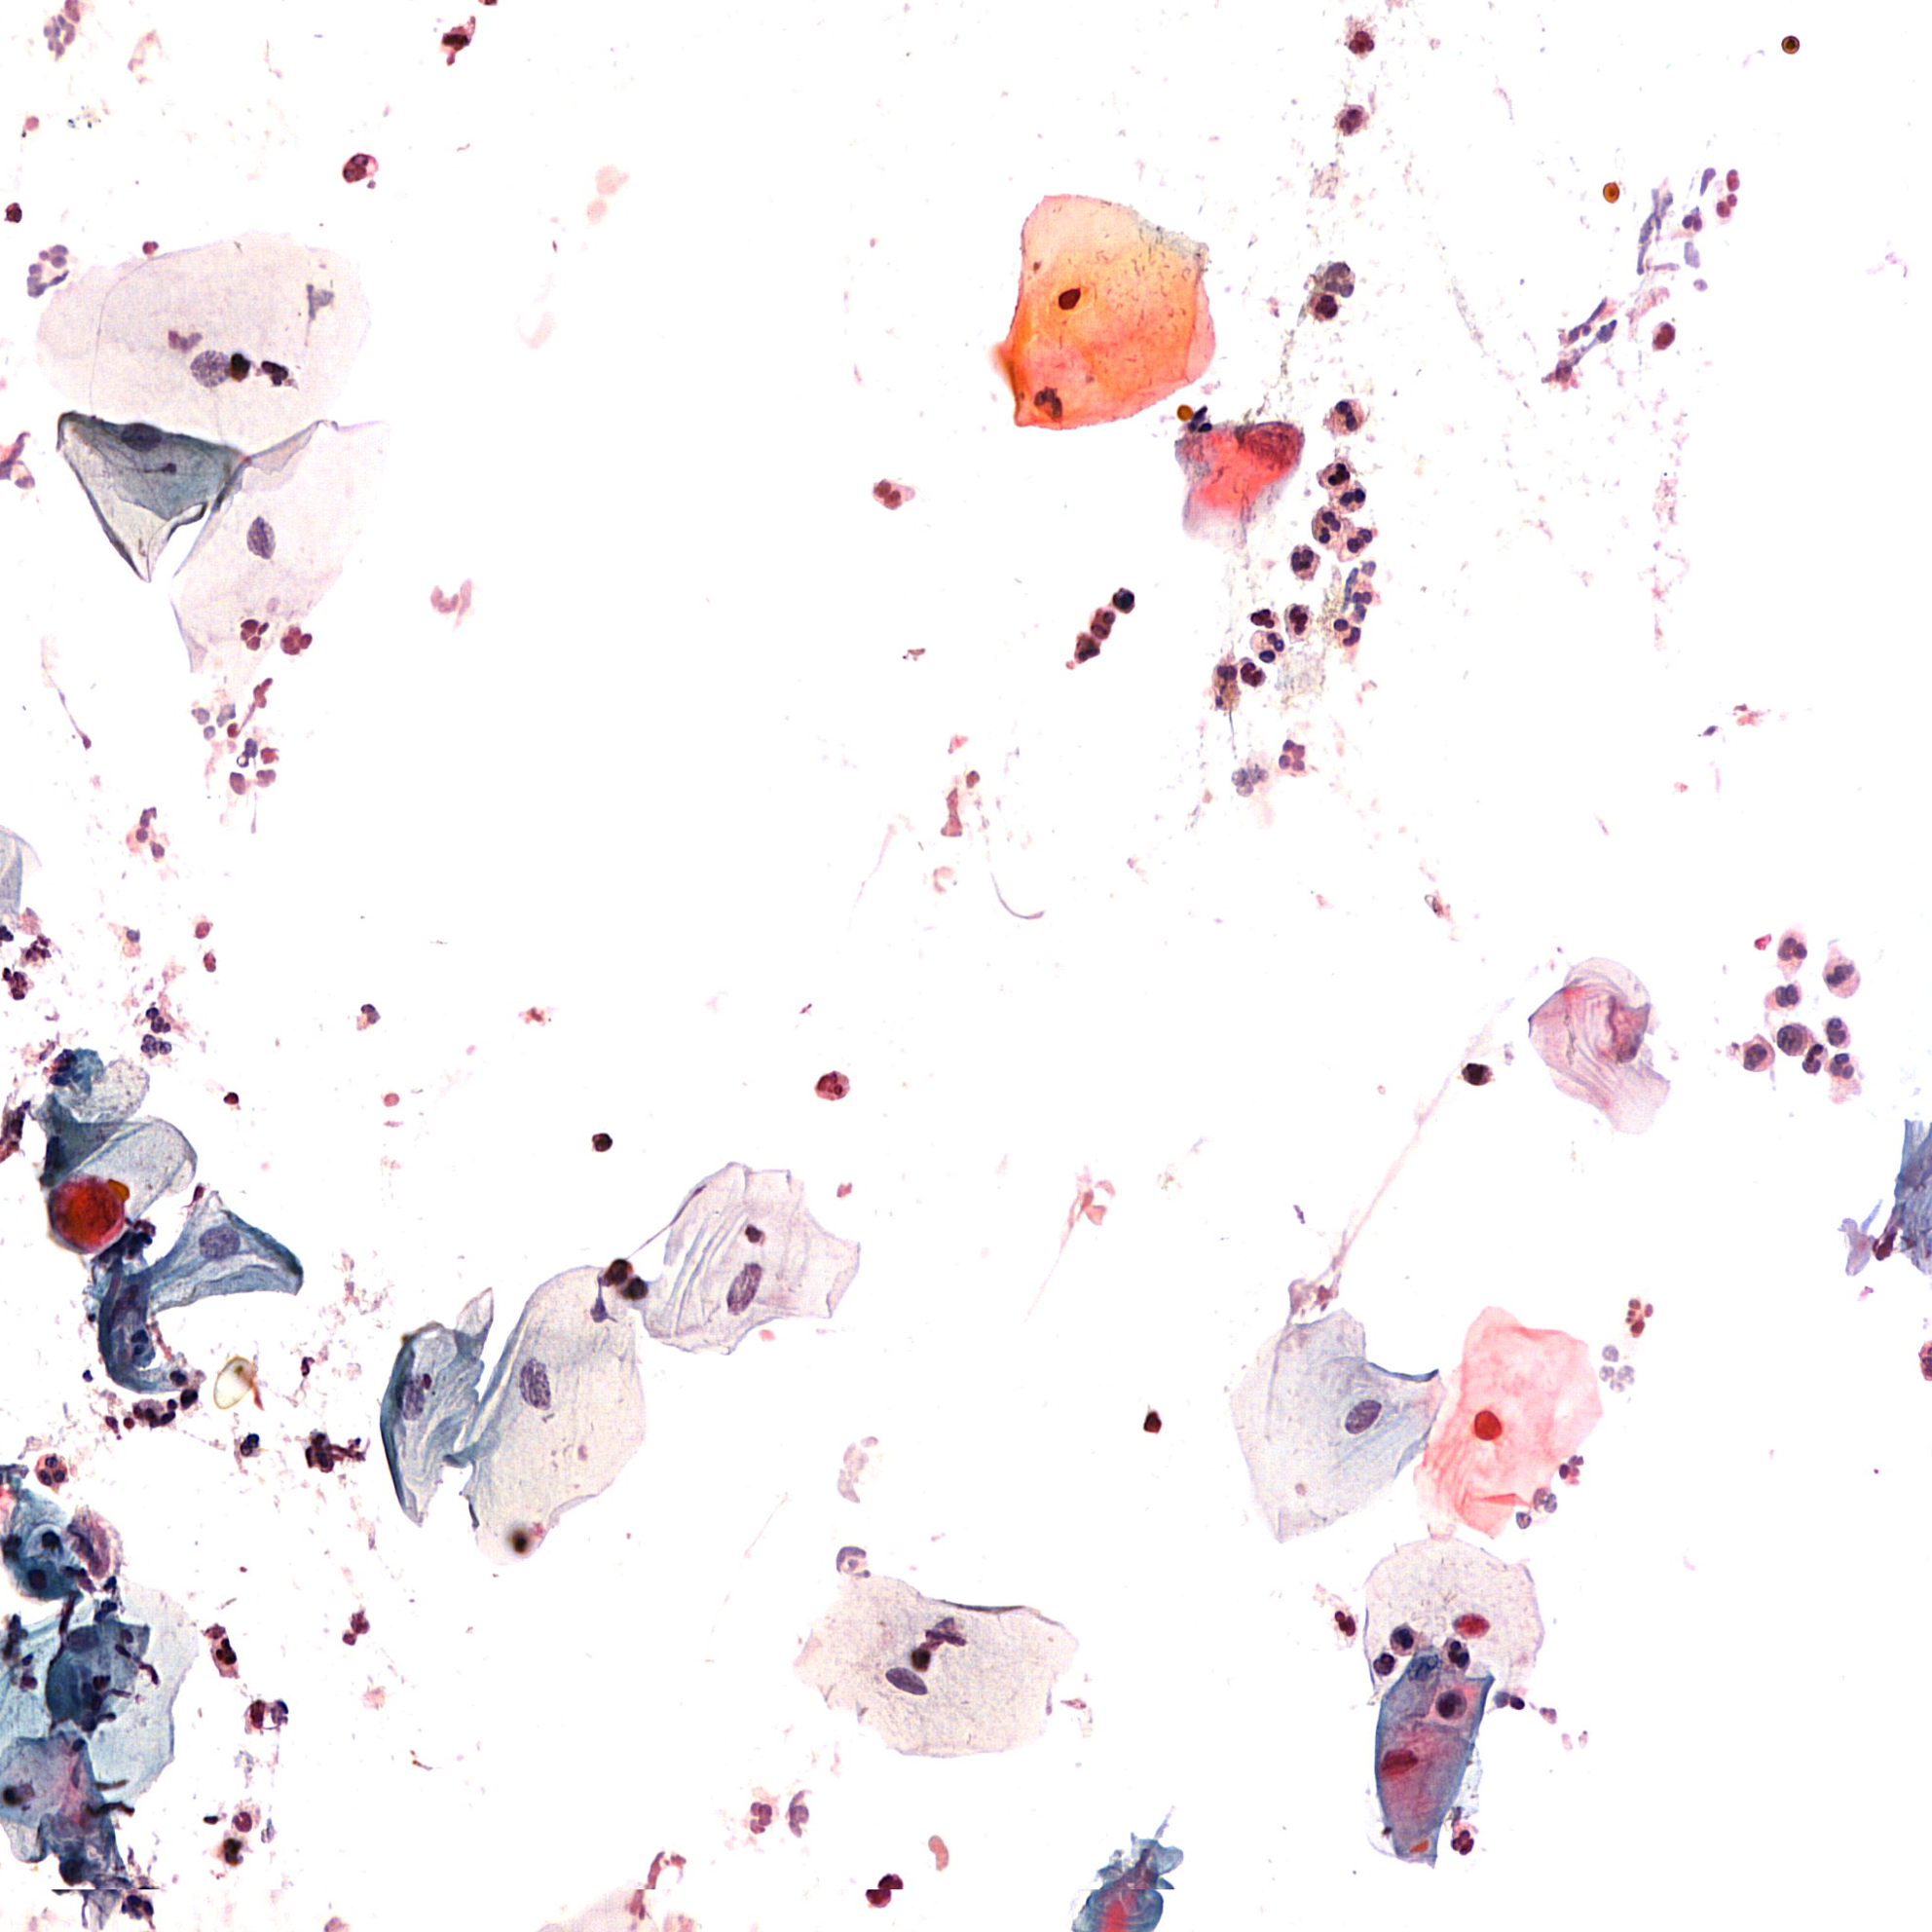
Papanicolaou-stained cervical smear.
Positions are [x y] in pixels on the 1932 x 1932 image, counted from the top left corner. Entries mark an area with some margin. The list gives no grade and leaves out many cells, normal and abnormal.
- [213 319]: normal cells (NILM)
- [167 1273]: abnormal cells (epithelial cell abnormality)
- [1515 1412]: normal cells (NILM)
- [36 1542]: normal cells (NILM)
- [928 1646]: normal cells (NILM)